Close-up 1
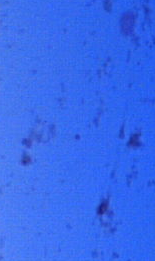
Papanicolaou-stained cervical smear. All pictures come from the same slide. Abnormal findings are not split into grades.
Classified as not interpretable.
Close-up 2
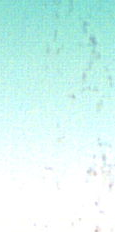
Classified as not interpretable.